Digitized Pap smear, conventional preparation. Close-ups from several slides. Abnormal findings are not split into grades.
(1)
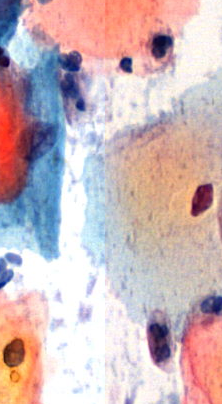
Negative for intraepithelial lesion or malignancy (NILM).
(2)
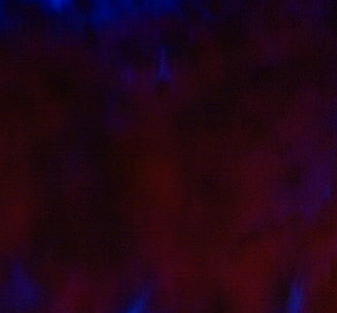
Read as not suitable for evaluation.
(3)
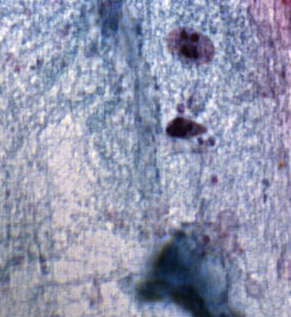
Interpretation: not suitable for evaluation.
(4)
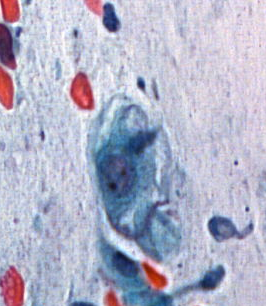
Seen here: negative for intraepithelial lesion or malignancy (NILM).
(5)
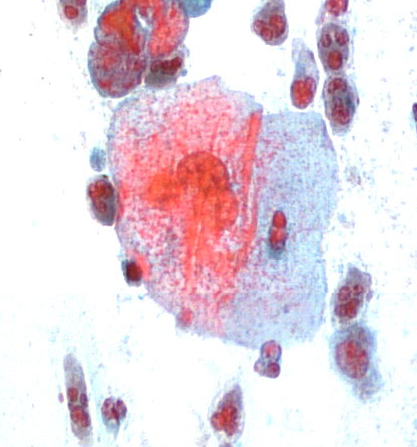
Seen here: not suitable for evaluation.
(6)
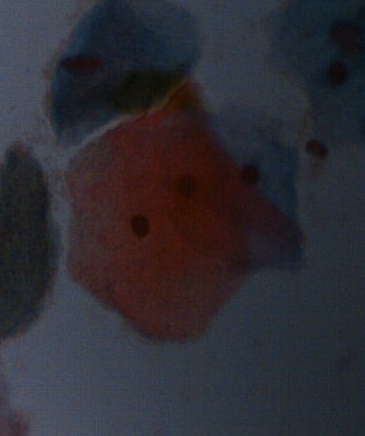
Seen here: negative for intraepithelial lesion or malignancy (NILM).
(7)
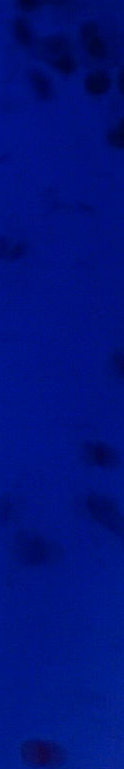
Not suitable for evaluation.
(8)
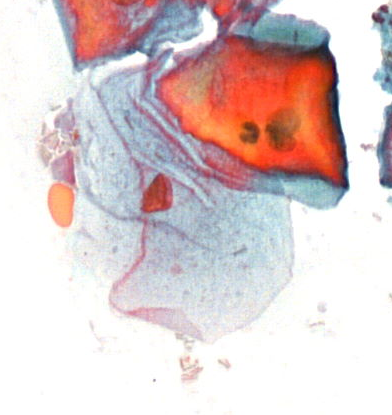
Seen here: negative for intraepithelial lesion or malignancy (NILM).